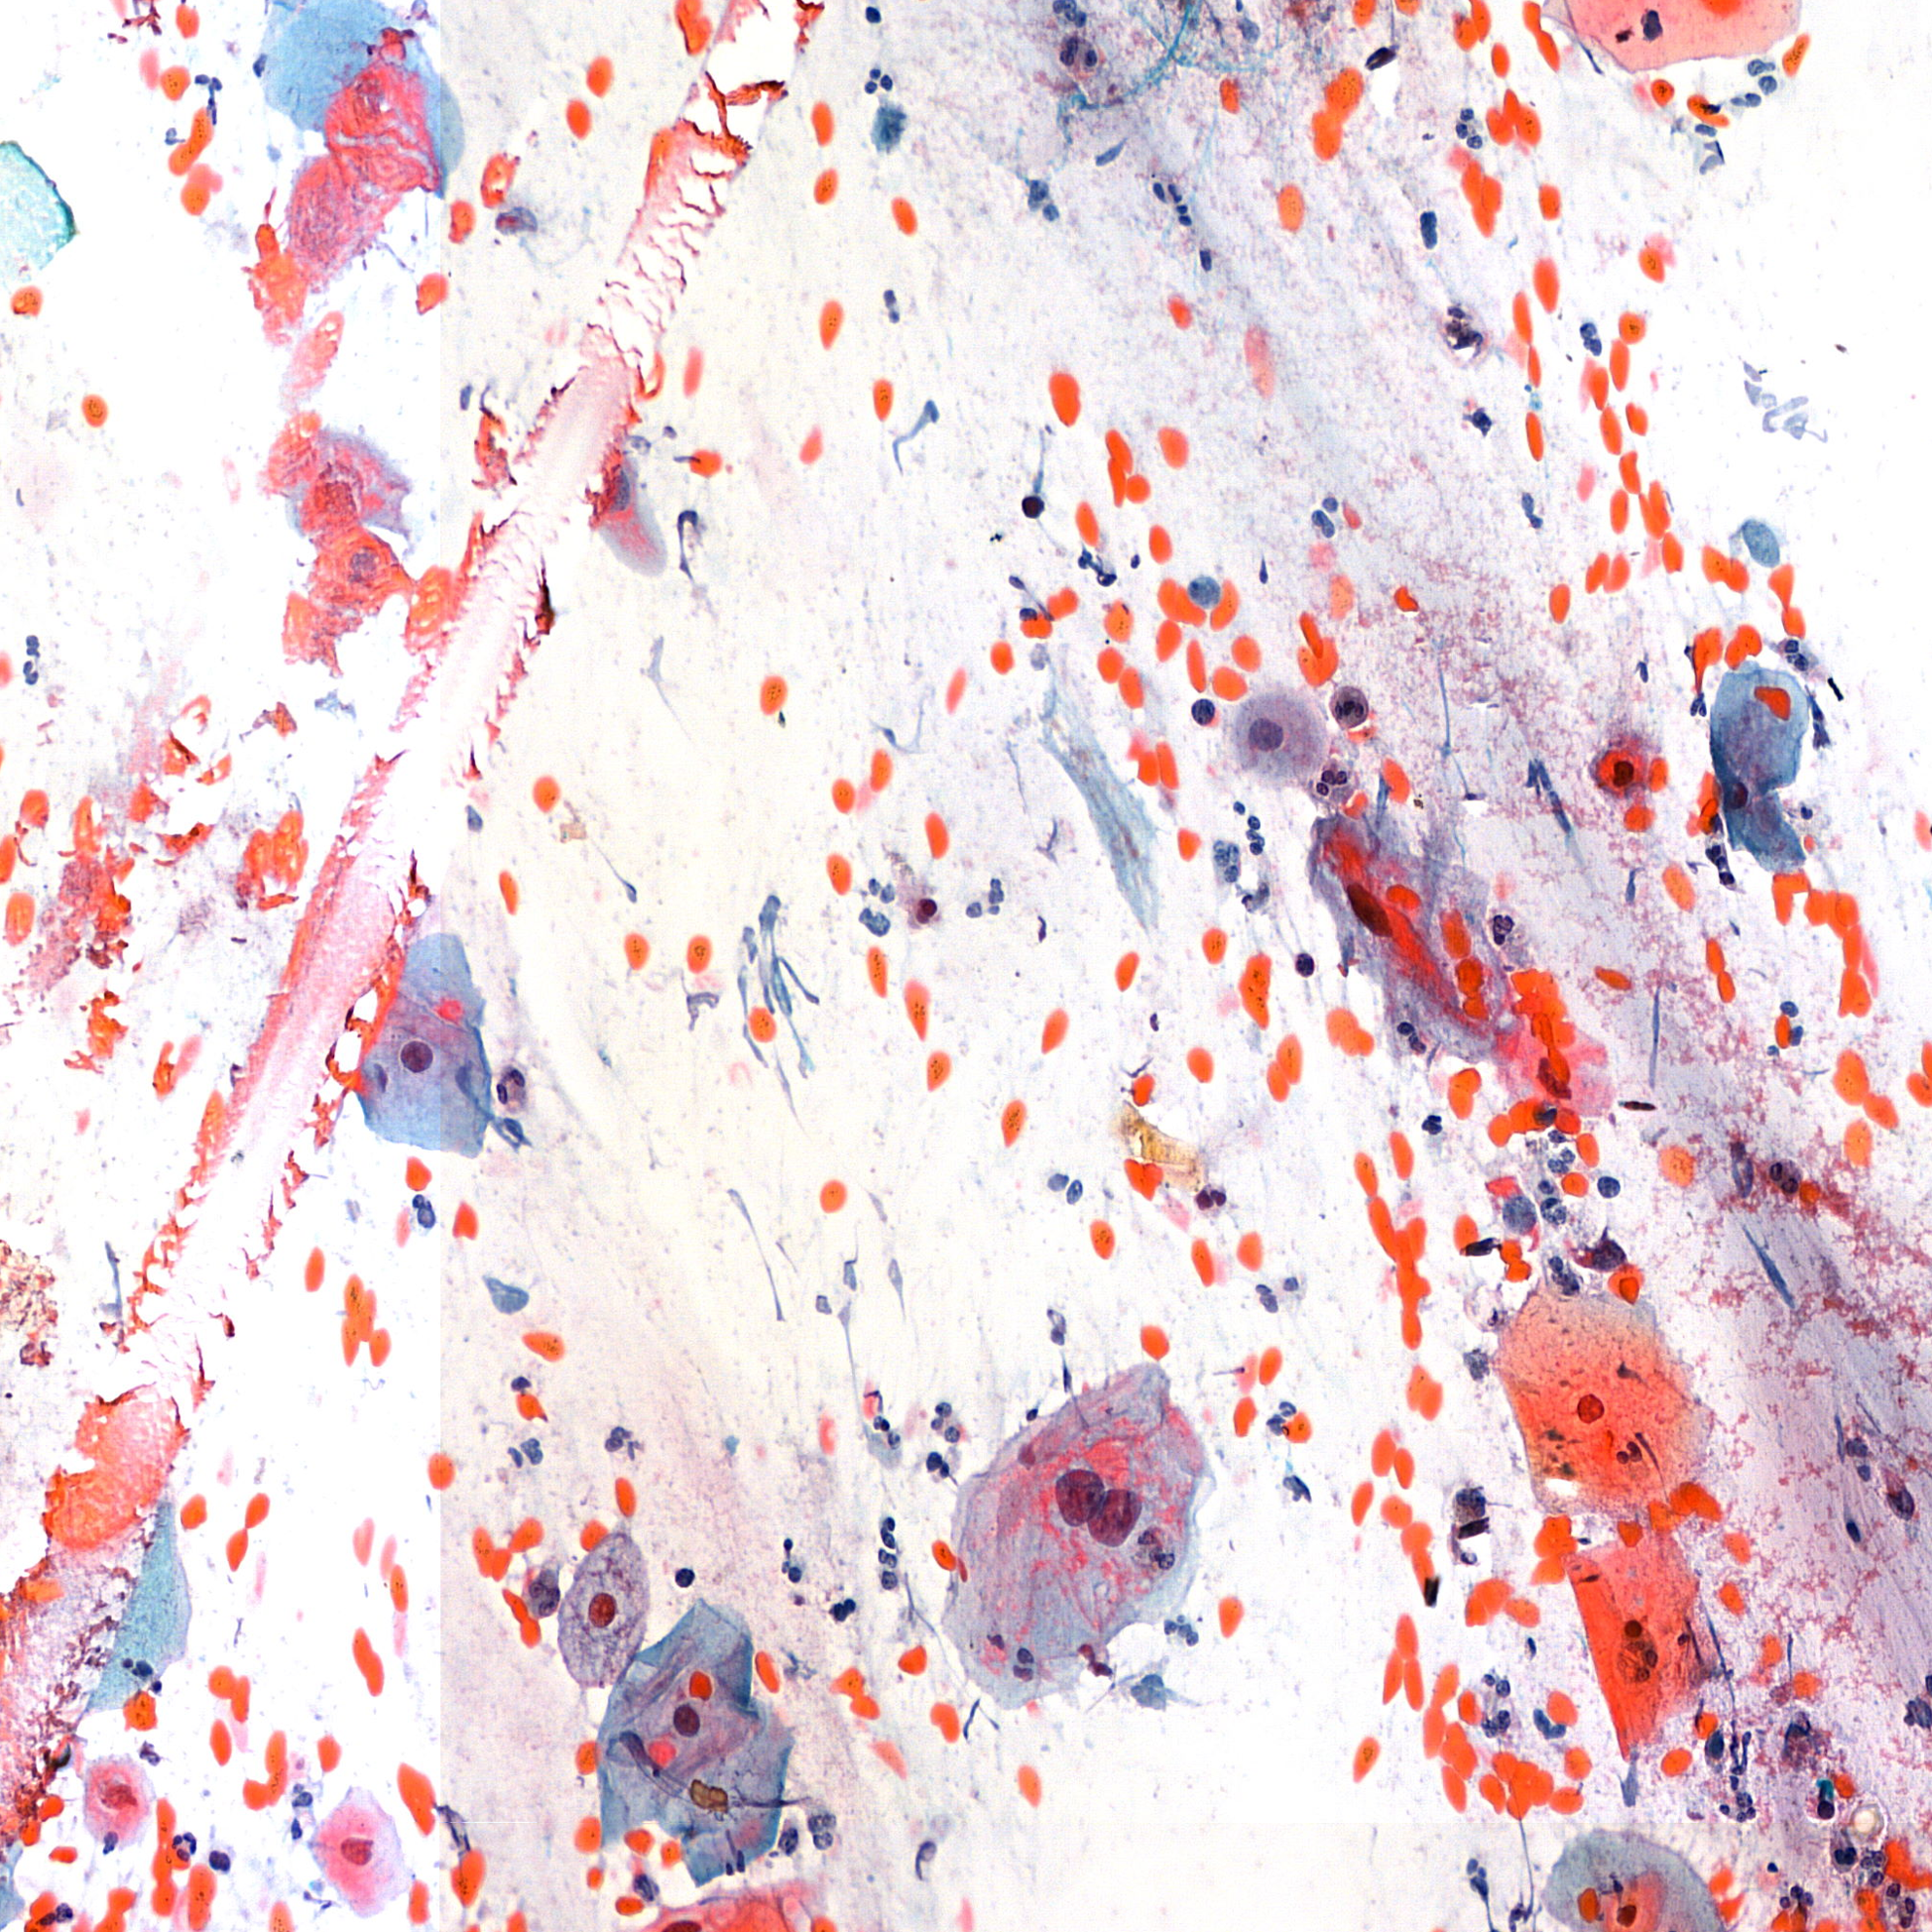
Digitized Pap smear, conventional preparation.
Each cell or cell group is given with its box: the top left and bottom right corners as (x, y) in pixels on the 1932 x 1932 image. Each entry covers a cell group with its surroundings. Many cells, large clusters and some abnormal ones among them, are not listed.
Epithelial cell abnormality: (860, 1276), (1296, 1791)
Normal, NILM: (1624, 579), (1893, 954)